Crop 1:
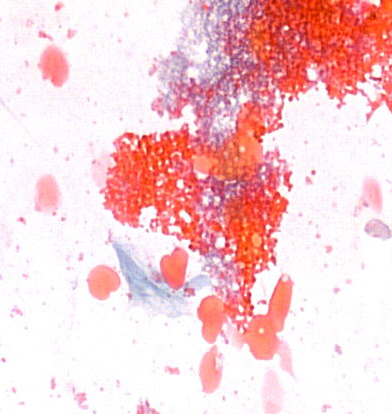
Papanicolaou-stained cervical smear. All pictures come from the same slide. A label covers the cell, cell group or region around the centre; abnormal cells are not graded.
Screening result: not interpretable
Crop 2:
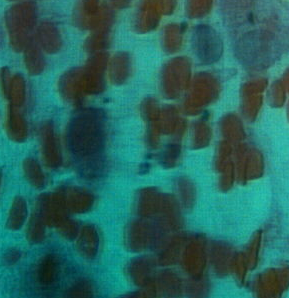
Screening result: not interpretable
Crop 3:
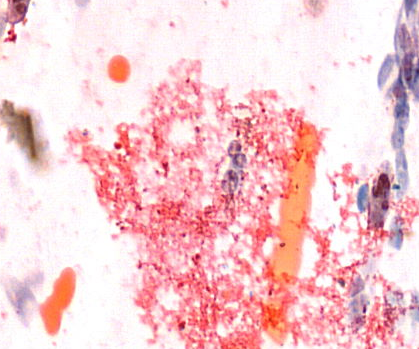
Screening result: not interpretable
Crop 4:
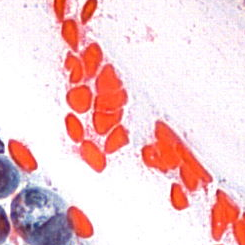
Screening result: not interpretable
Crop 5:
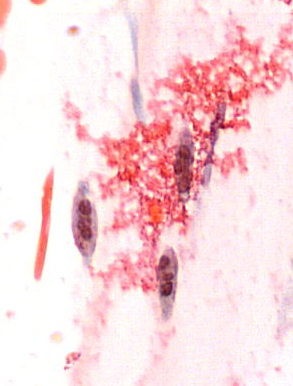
Screening result: not interpretable